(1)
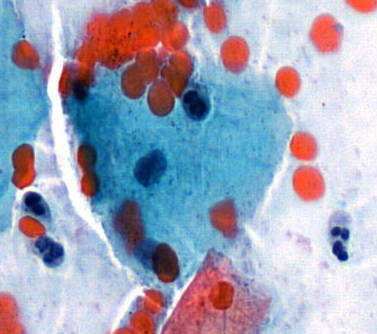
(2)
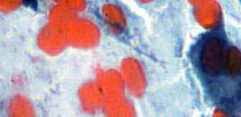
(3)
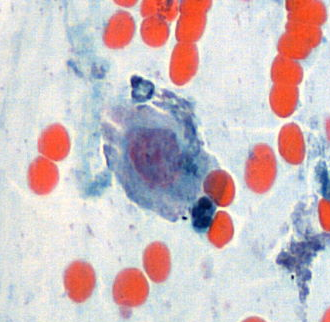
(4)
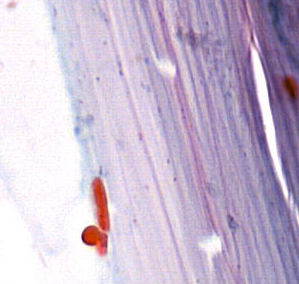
Papanicolaou-stained cervical smear.
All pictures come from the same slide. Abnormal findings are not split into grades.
Image 1: normal, NILM
Image 2: not interpretable
Image 3: abnormal cells (epithelial cell abnormality)
Image 4: not interpretable